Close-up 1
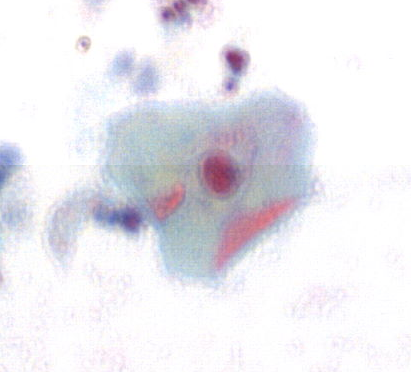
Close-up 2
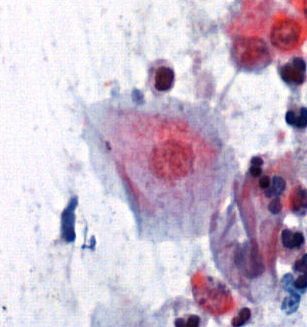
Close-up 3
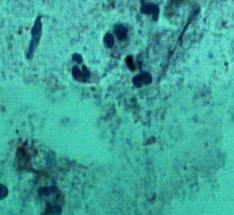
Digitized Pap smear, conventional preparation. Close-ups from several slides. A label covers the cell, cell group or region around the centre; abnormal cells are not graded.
Close-up 1: not interpretable
Close-up 2: epithelial cell abnormality
Close-up 3: not interpretable